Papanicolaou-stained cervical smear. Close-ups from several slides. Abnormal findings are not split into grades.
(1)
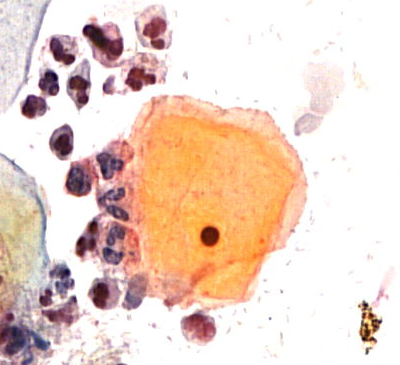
Screening result: normal cells (NILM)
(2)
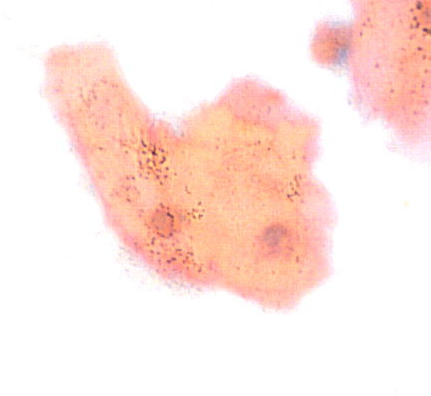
Screening result: unsuitable for assessment
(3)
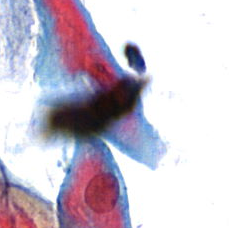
Screening result: normal cells (NILM)
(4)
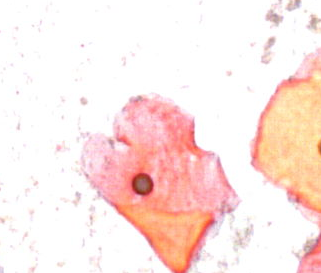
Screening result: normal cells (NILM)